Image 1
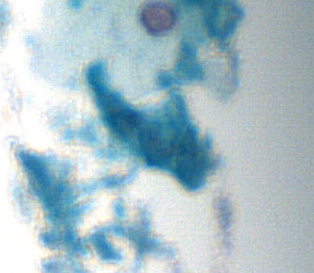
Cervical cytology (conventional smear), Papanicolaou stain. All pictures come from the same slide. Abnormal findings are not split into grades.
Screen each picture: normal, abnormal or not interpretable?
Interpretation: not suitable for evaluation.
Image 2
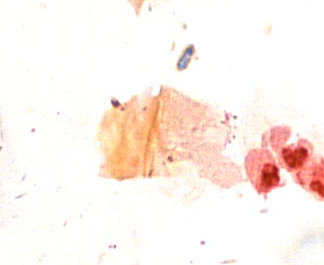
Interpretation: not suitable for evaluation.
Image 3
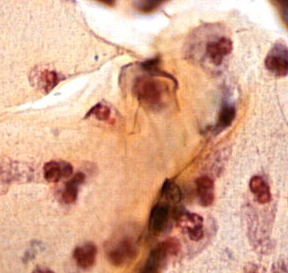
Read as negative for intraepithelial lesion or malignancy (NILM).
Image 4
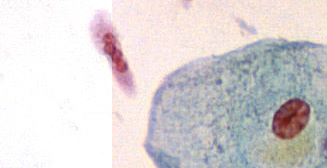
Classified as negative for intraepithelial lesion or malignancy (NILM).
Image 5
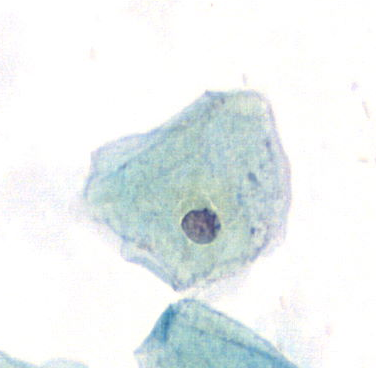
Read as negative for intraepithelial lesion or malignancy (NILM).
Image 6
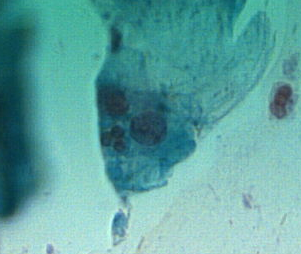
Seen here: negative for intraepithelial lesion or malignancy (NILM).